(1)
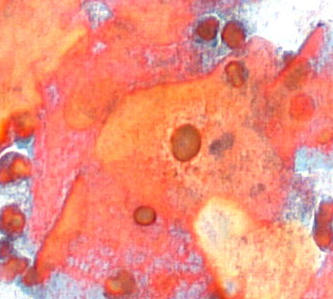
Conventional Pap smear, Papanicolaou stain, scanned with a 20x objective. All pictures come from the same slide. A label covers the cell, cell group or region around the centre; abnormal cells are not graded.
Interpretation: no epithelial abnormality (NILM).
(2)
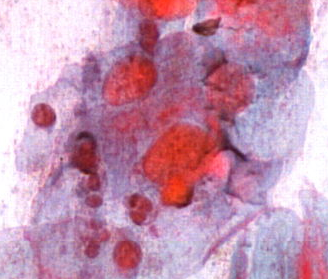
Seen here: abnormal cells (epithelial cell abnormality).
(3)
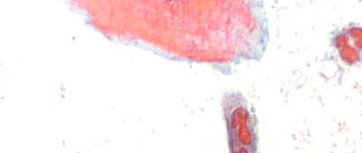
Read as unsuitable for assessment.
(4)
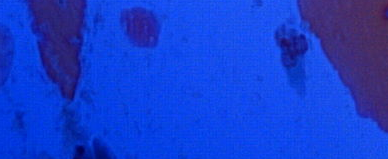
Seen here: unsuitable for assessment.
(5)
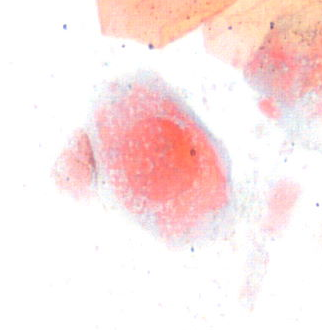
Seen here: unsuitable for assessment.